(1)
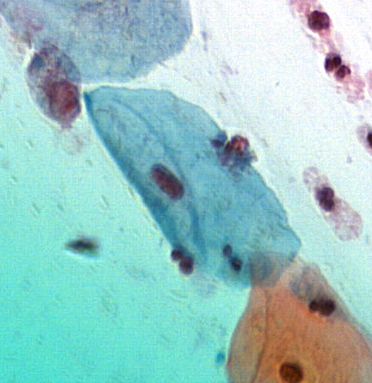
Cervical cytology (conventional smear), Papanicolaou stain.
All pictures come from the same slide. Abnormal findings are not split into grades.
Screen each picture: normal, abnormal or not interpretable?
Read as no epithelial abnormality (NILM).
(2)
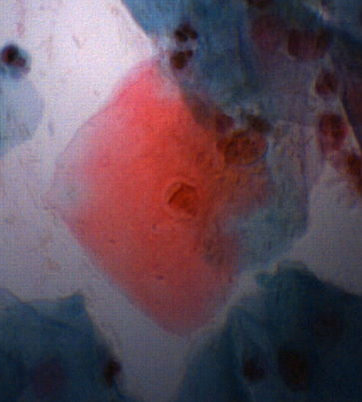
Classified as no epithelial abnormality (NILM).
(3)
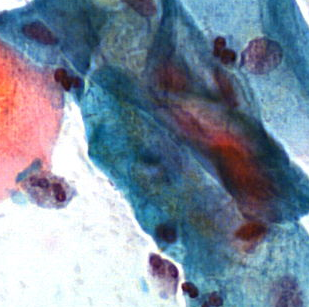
Seen here: no epithelial abnormality (NILM).
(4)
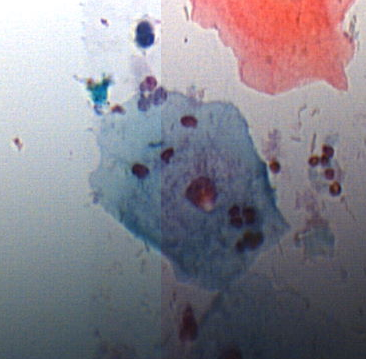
Classified as no epithelial abnormality (NILM).